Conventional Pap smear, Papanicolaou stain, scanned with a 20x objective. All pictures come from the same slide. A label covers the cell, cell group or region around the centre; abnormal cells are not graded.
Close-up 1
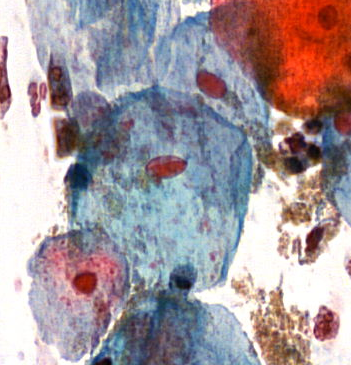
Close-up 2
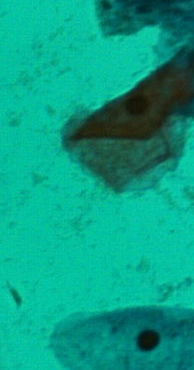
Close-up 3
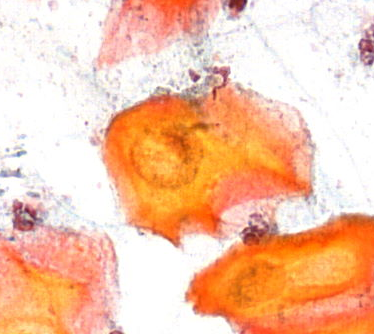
{"close-up_1": "normal cells (NILM)", "close-up_2": "normal cells (NILM)", "close-up_3": "abnormal cells (epithelial cell abnormality)"}